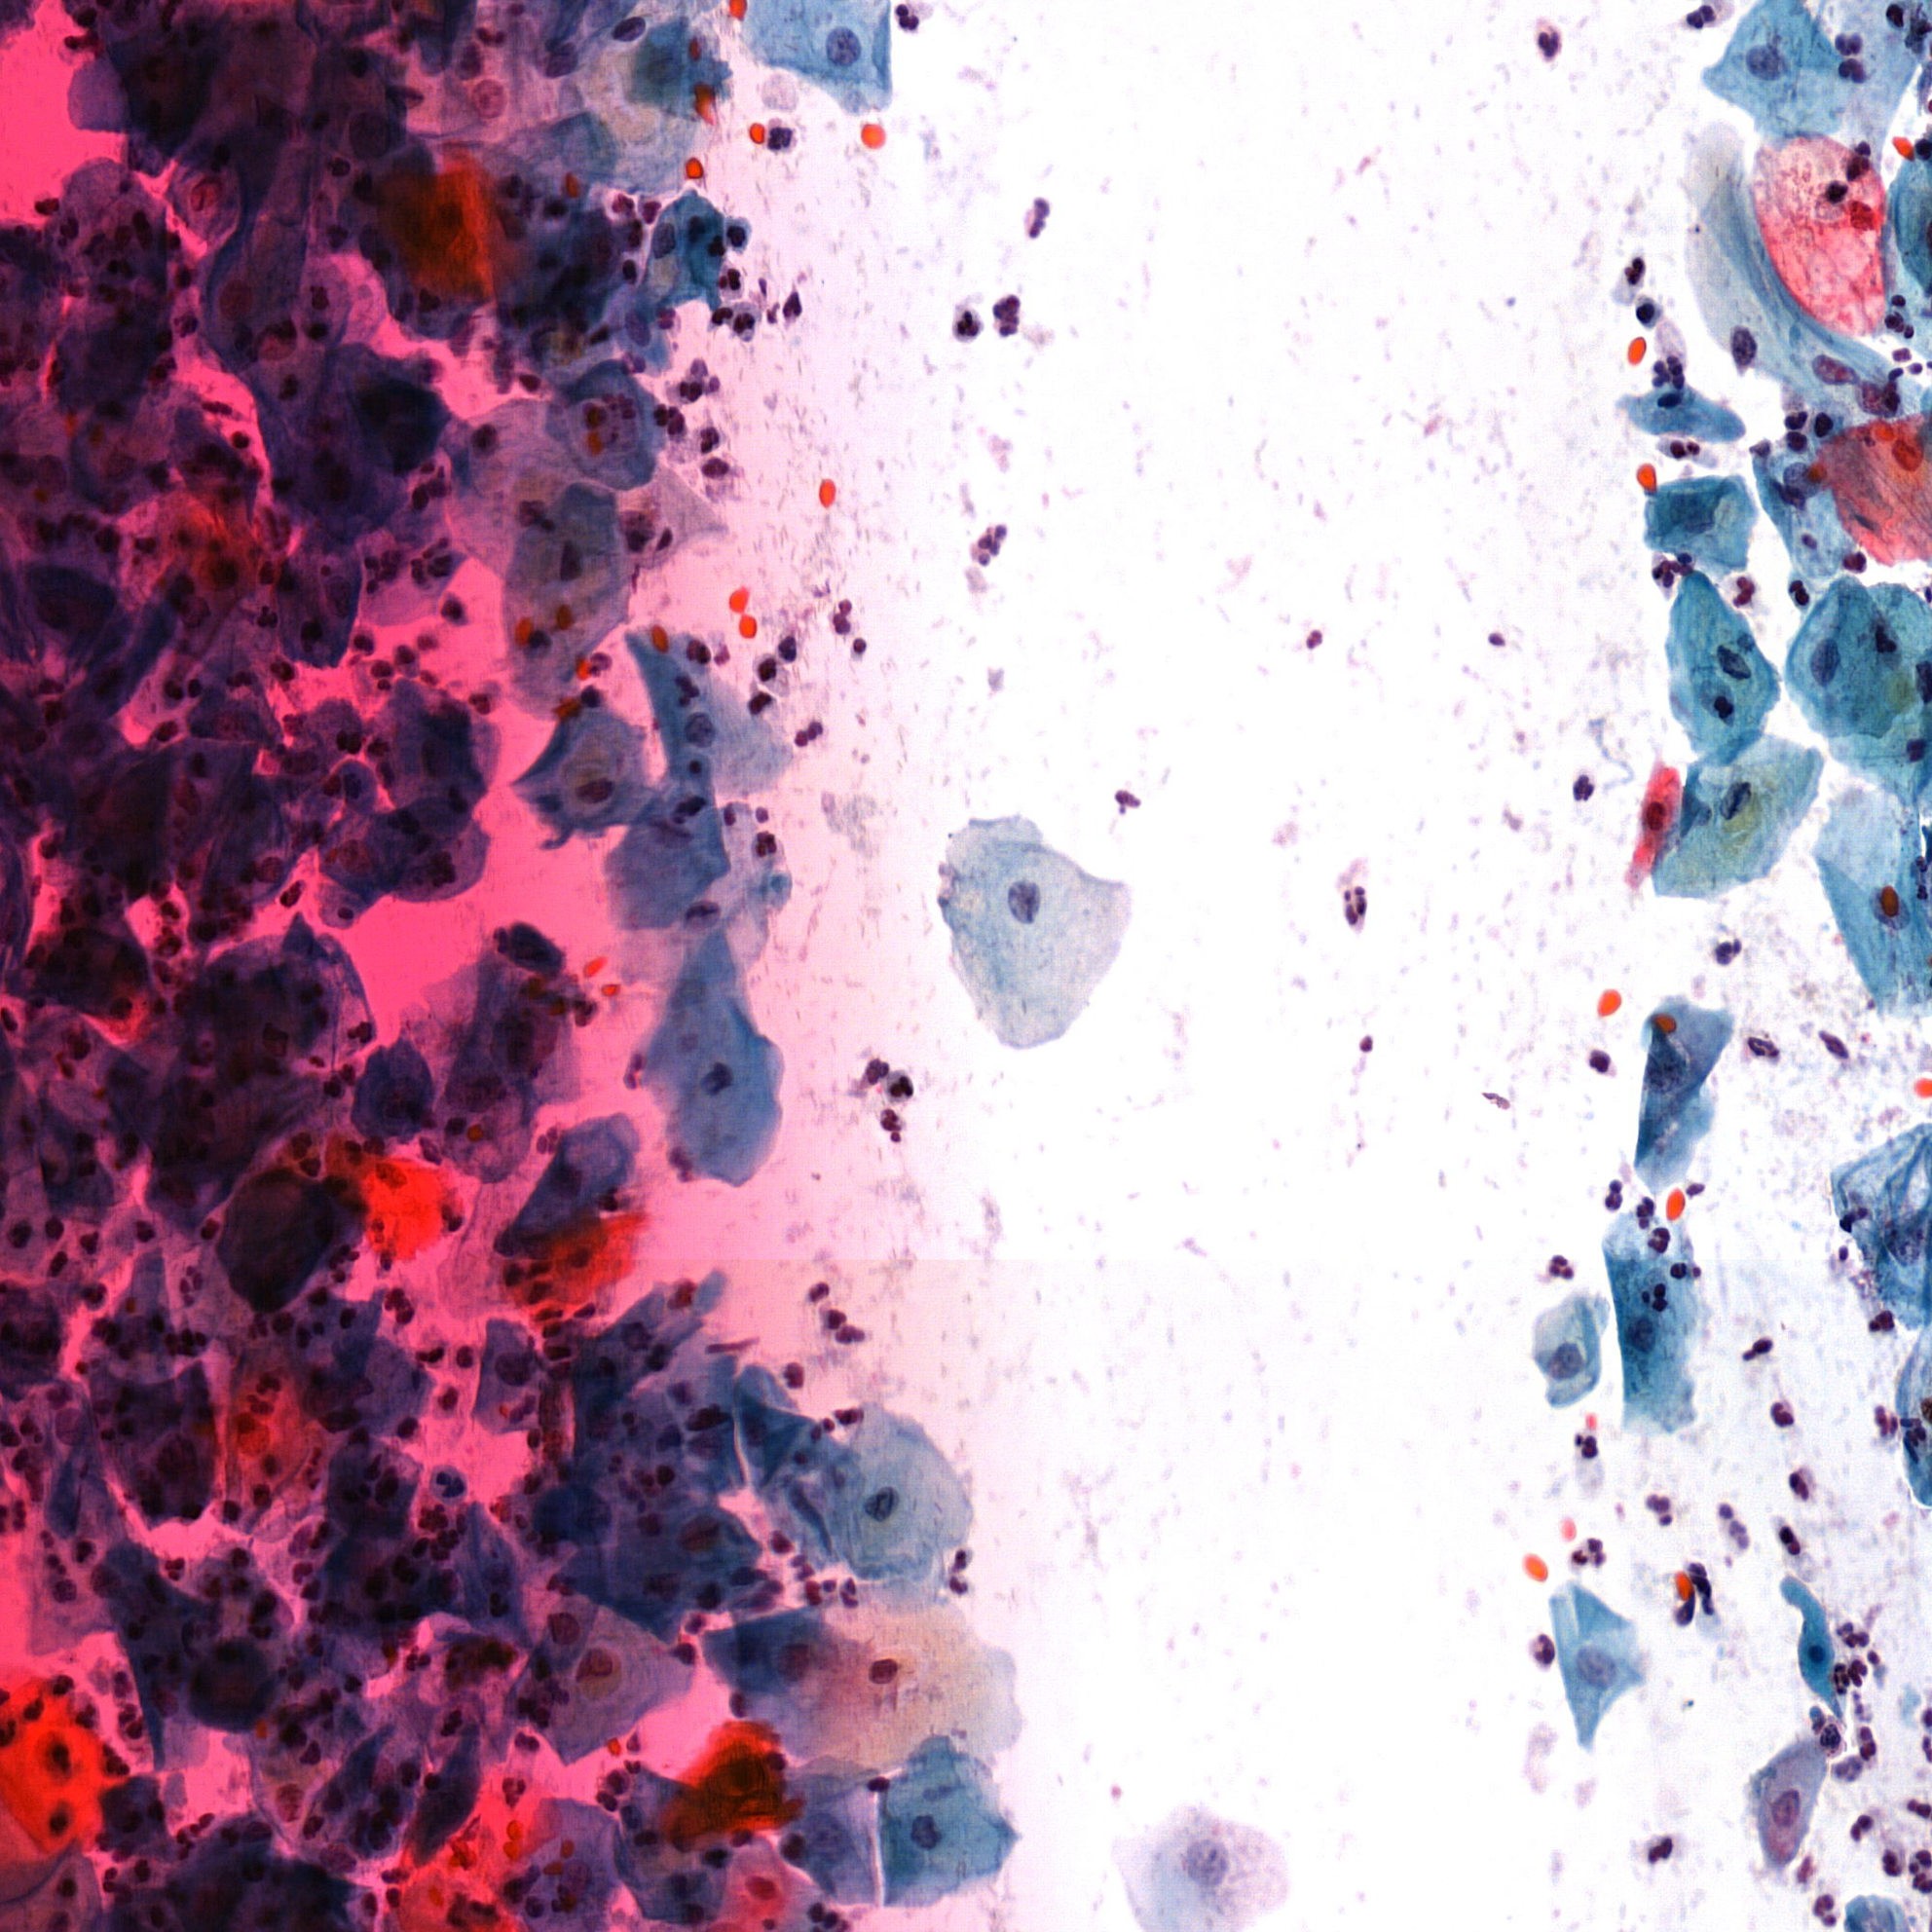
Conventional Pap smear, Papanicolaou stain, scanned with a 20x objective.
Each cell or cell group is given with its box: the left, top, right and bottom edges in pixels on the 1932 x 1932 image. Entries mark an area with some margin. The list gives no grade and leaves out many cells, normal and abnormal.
1. Epithelial cell abnormality: left=1689, top=334, right=1932, bottom=648
2. Normal, NILM: left=851, top=728, right=1217, bottom=1134
3. Epithelial cell abnormality: left=1749, top=1044, right=1932, bottom=1412